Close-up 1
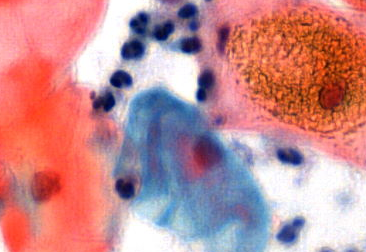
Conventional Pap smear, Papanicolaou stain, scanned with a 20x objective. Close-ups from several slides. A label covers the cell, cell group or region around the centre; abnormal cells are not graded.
Not suitable for evaluation.
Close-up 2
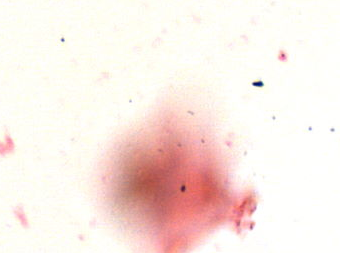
Read as not suitable for evaluation.
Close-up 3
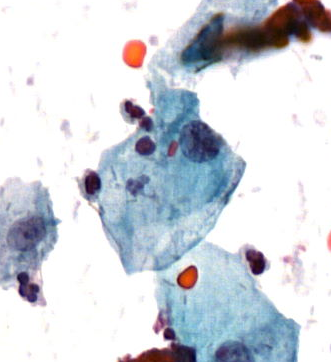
Interpretation: abnormal epithelial cells.
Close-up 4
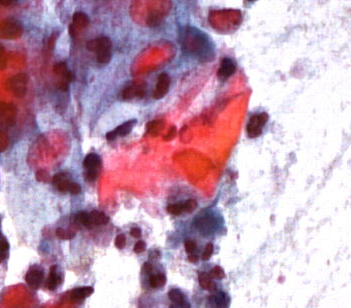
Interpretation: abnormal epithelial cells.